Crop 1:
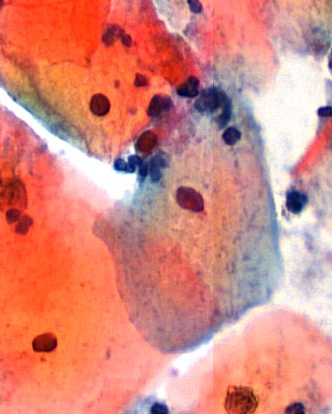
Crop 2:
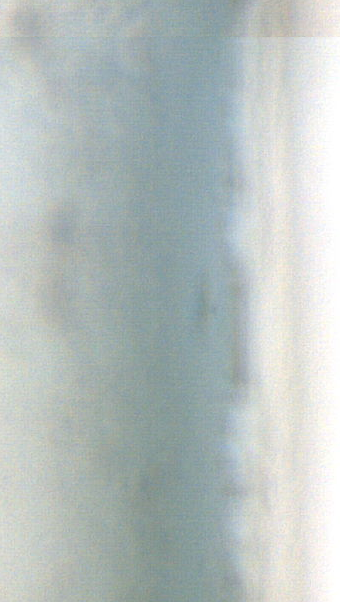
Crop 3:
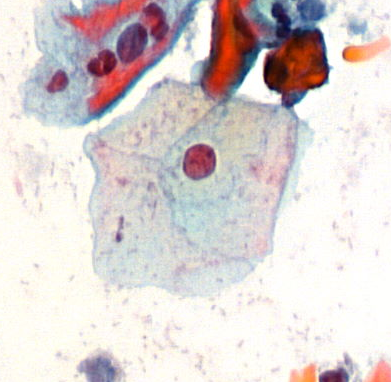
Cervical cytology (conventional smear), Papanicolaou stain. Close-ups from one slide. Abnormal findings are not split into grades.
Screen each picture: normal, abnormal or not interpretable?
Crop 1: negative for intraepithelial lesion or malignancy (NILM)
Crop 2: not suitable for evaluation
Crop 3: negative for intraepithelial lesion or malignancy (NILM)